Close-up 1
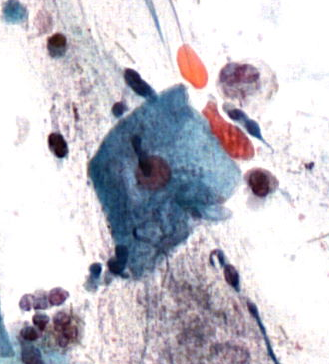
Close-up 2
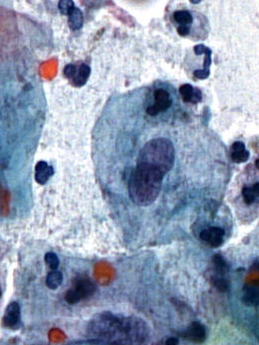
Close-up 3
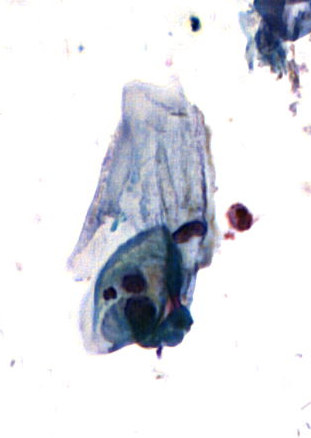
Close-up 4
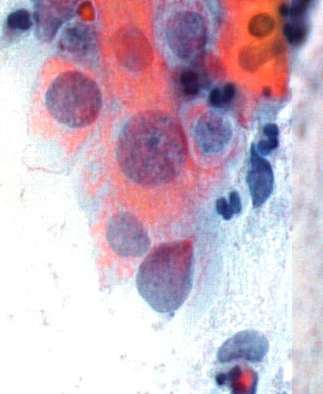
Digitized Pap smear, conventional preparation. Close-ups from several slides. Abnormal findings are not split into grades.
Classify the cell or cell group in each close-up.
Close-up 1: normal cells (NILM)
Close-up 2: abnormal cells (epithelial cell abnormality)
Close-up 3: normal cells (NILM)
Close-up 4: abnormal cells (epithelial cell abnormality)